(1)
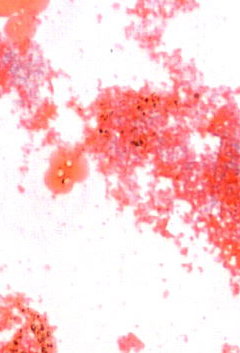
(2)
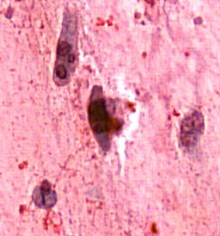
Digitized Pap smear, conventional preparation.
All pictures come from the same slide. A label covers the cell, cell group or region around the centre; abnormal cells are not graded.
Image 1: unsuitable for assessment
Image 2: unsuitable for assessment